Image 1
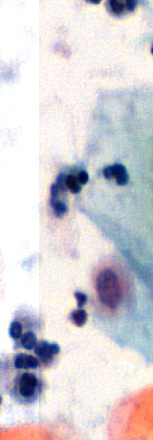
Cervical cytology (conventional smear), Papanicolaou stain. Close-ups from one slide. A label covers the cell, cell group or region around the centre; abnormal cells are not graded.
Seen here: unsuitable for assessment.
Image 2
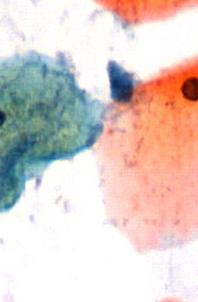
Interpretation: unsuitable for assessment.
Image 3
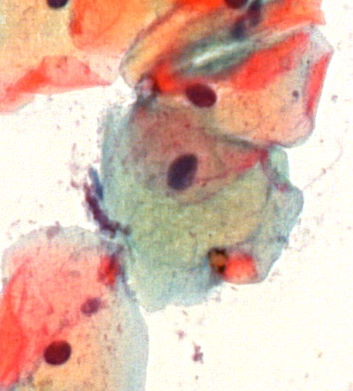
Interpretation: negative for intraepithelial lesion or malignancy (NILM).
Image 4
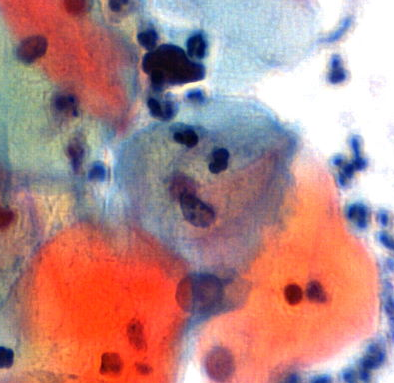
Unsuitable for assessment.